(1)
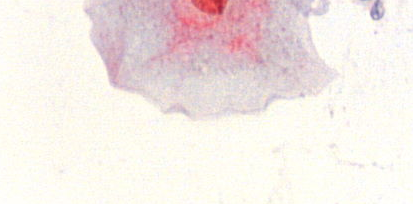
Conventional Pap smear, Papanicolaou stain, scanned with a 20x objective.
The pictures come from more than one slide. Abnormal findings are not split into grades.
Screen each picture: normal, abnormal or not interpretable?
Classified as not interpretable.
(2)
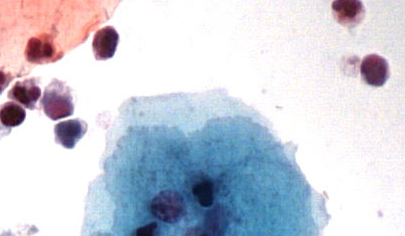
Interpretation: negative for intraepithelial lesion or malignancy (NILM).
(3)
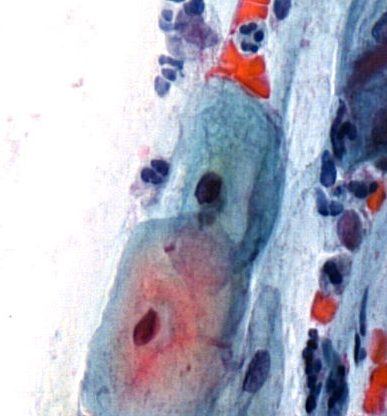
Interpretation: negative for intraepithelial lesion or malignancy (NILM).
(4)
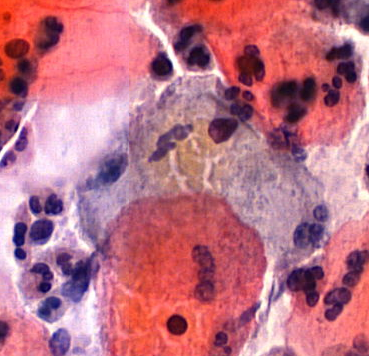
Seen here: negative for intraepithelial lesion or malignancy (NILM).
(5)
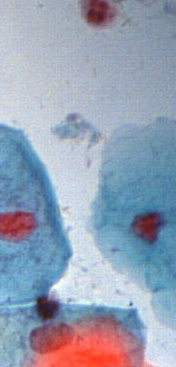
Seen here: negative for intraepithelial lesion or malignancy (NILM).
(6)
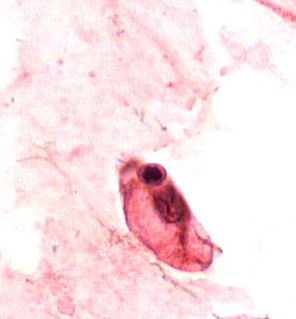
Interpretation: not interpretable.
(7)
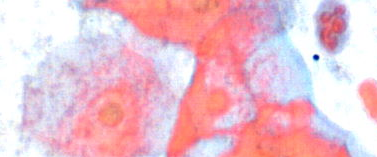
Interpretation: not interpretable.
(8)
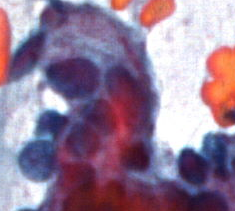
Interpretation: abnormal epithelial cells.